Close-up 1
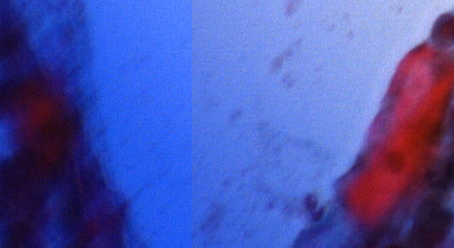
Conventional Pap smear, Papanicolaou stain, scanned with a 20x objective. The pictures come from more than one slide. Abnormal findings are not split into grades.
Classified as not suitable for evaluation.
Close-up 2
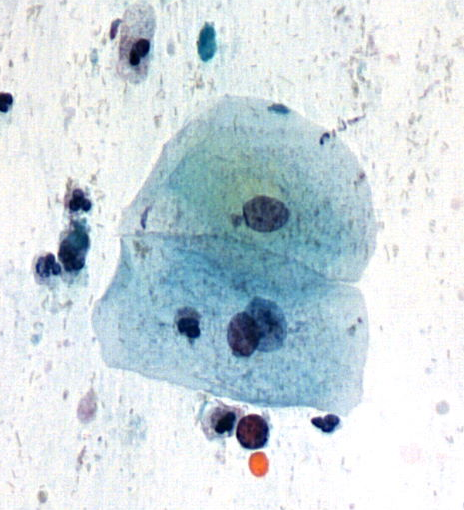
Seen here: negative for intraepithelial lesion or malignancy (NILM).
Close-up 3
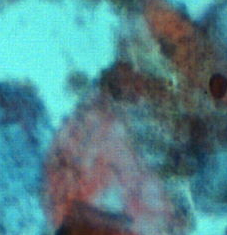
Seen here: not suitable for evaluation.
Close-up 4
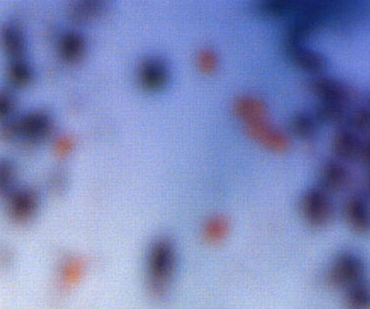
Not suitable for evaluation.
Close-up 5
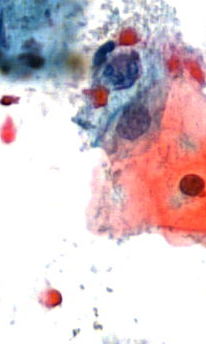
Classified as epithelial cell abnormality.
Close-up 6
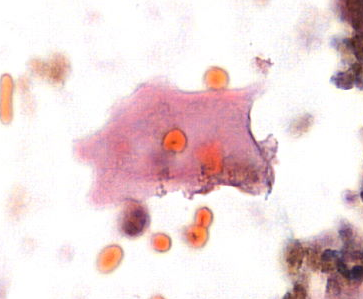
Classified as not suitable for evaluation.
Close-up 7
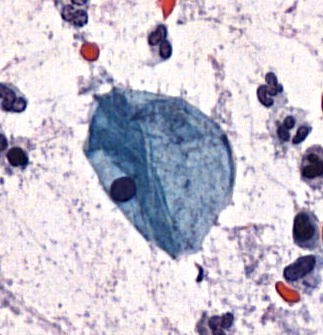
Negative for intraepithelial lesion or malignancy (NILM).
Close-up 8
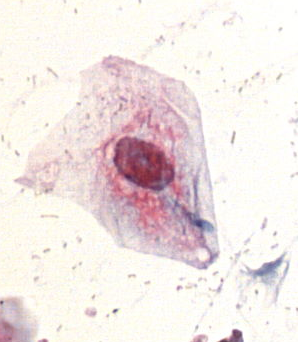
Seen here: epithelial cell abnormality.